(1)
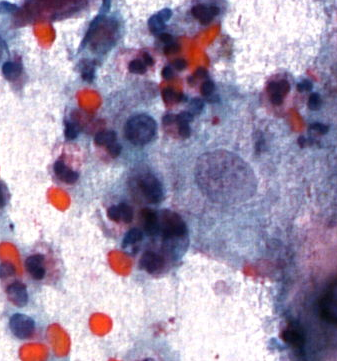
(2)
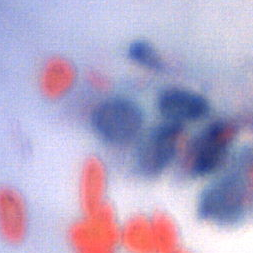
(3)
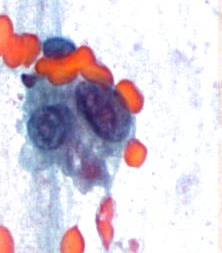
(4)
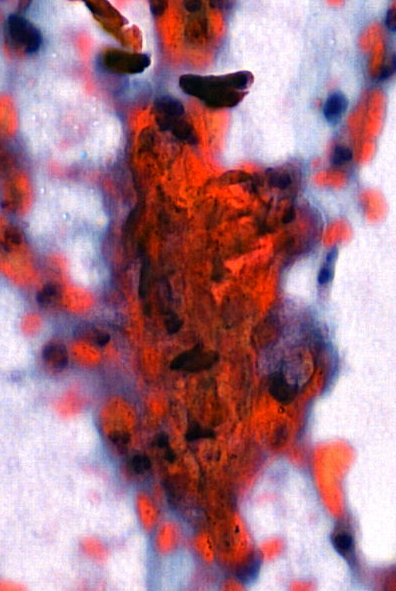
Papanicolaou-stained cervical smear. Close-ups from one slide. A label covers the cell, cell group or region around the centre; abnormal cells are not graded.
Image 1: abnormal epithelial cells
Image 2: abnormal epithelial cells
Image 3: abnormal epithelial cells
Image 4: abnormal epithelial cells